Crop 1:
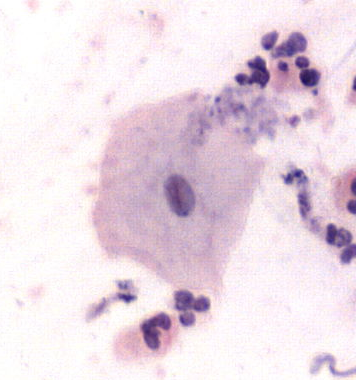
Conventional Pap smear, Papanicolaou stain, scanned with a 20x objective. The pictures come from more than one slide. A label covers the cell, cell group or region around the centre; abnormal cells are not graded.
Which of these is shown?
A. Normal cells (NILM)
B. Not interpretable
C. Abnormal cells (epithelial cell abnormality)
A. Normal cells (NILM)
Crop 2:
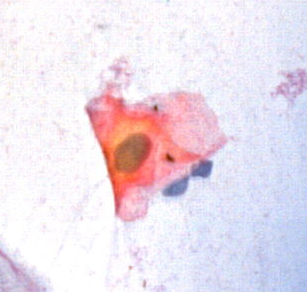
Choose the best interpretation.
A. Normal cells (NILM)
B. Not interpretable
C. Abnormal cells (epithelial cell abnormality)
C. Abnormal cells (epithelial cell abnormality)
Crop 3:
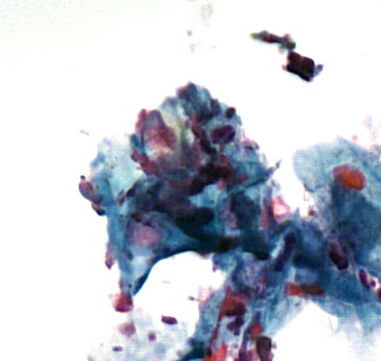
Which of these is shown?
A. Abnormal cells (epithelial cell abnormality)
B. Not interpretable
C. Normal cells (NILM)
C. Normal cells (NILM)